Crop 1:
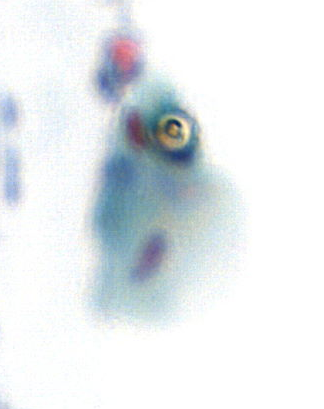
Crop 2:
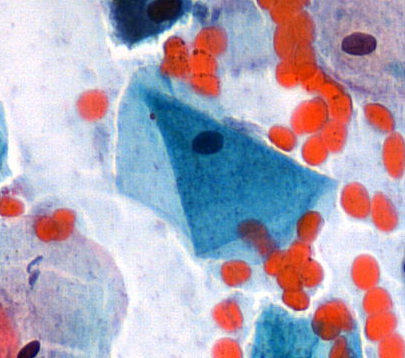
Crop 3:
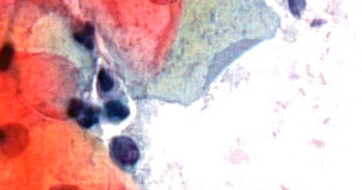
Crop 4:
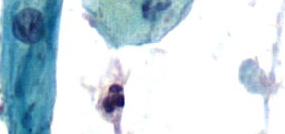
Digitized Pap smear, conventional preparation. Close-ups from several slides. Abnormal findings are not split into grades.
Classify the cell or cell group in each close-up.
Crop 1: not interpretable
Crop 2: negative for intraepithelial lesion or malignancy (NILM)
Crop 3: not interpretable
Crop 4: abnormal cells (epithelial cell abnormality)